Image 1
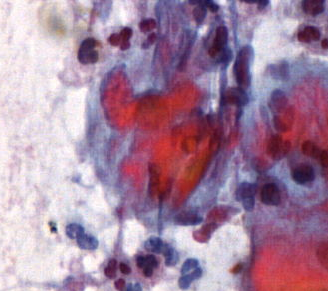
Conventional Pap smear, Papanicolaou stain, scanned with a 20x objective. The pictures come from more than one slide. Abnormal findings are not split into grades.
Interpretation: epithelial cell abnormality.
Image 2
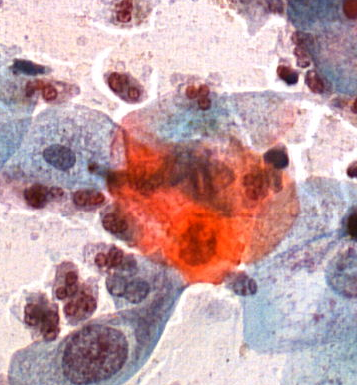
Read as epithelial cell abnormality.
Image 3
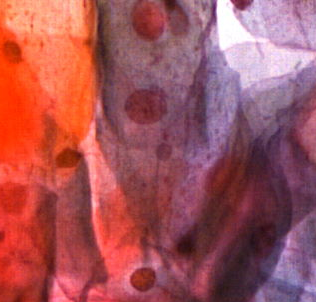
Seen here: normal, NILM.
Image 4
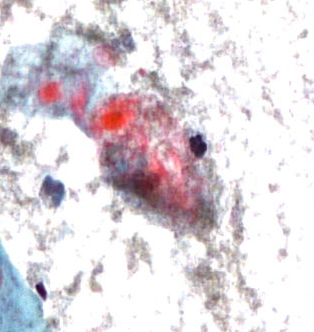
Read as not suitable for evaluation.